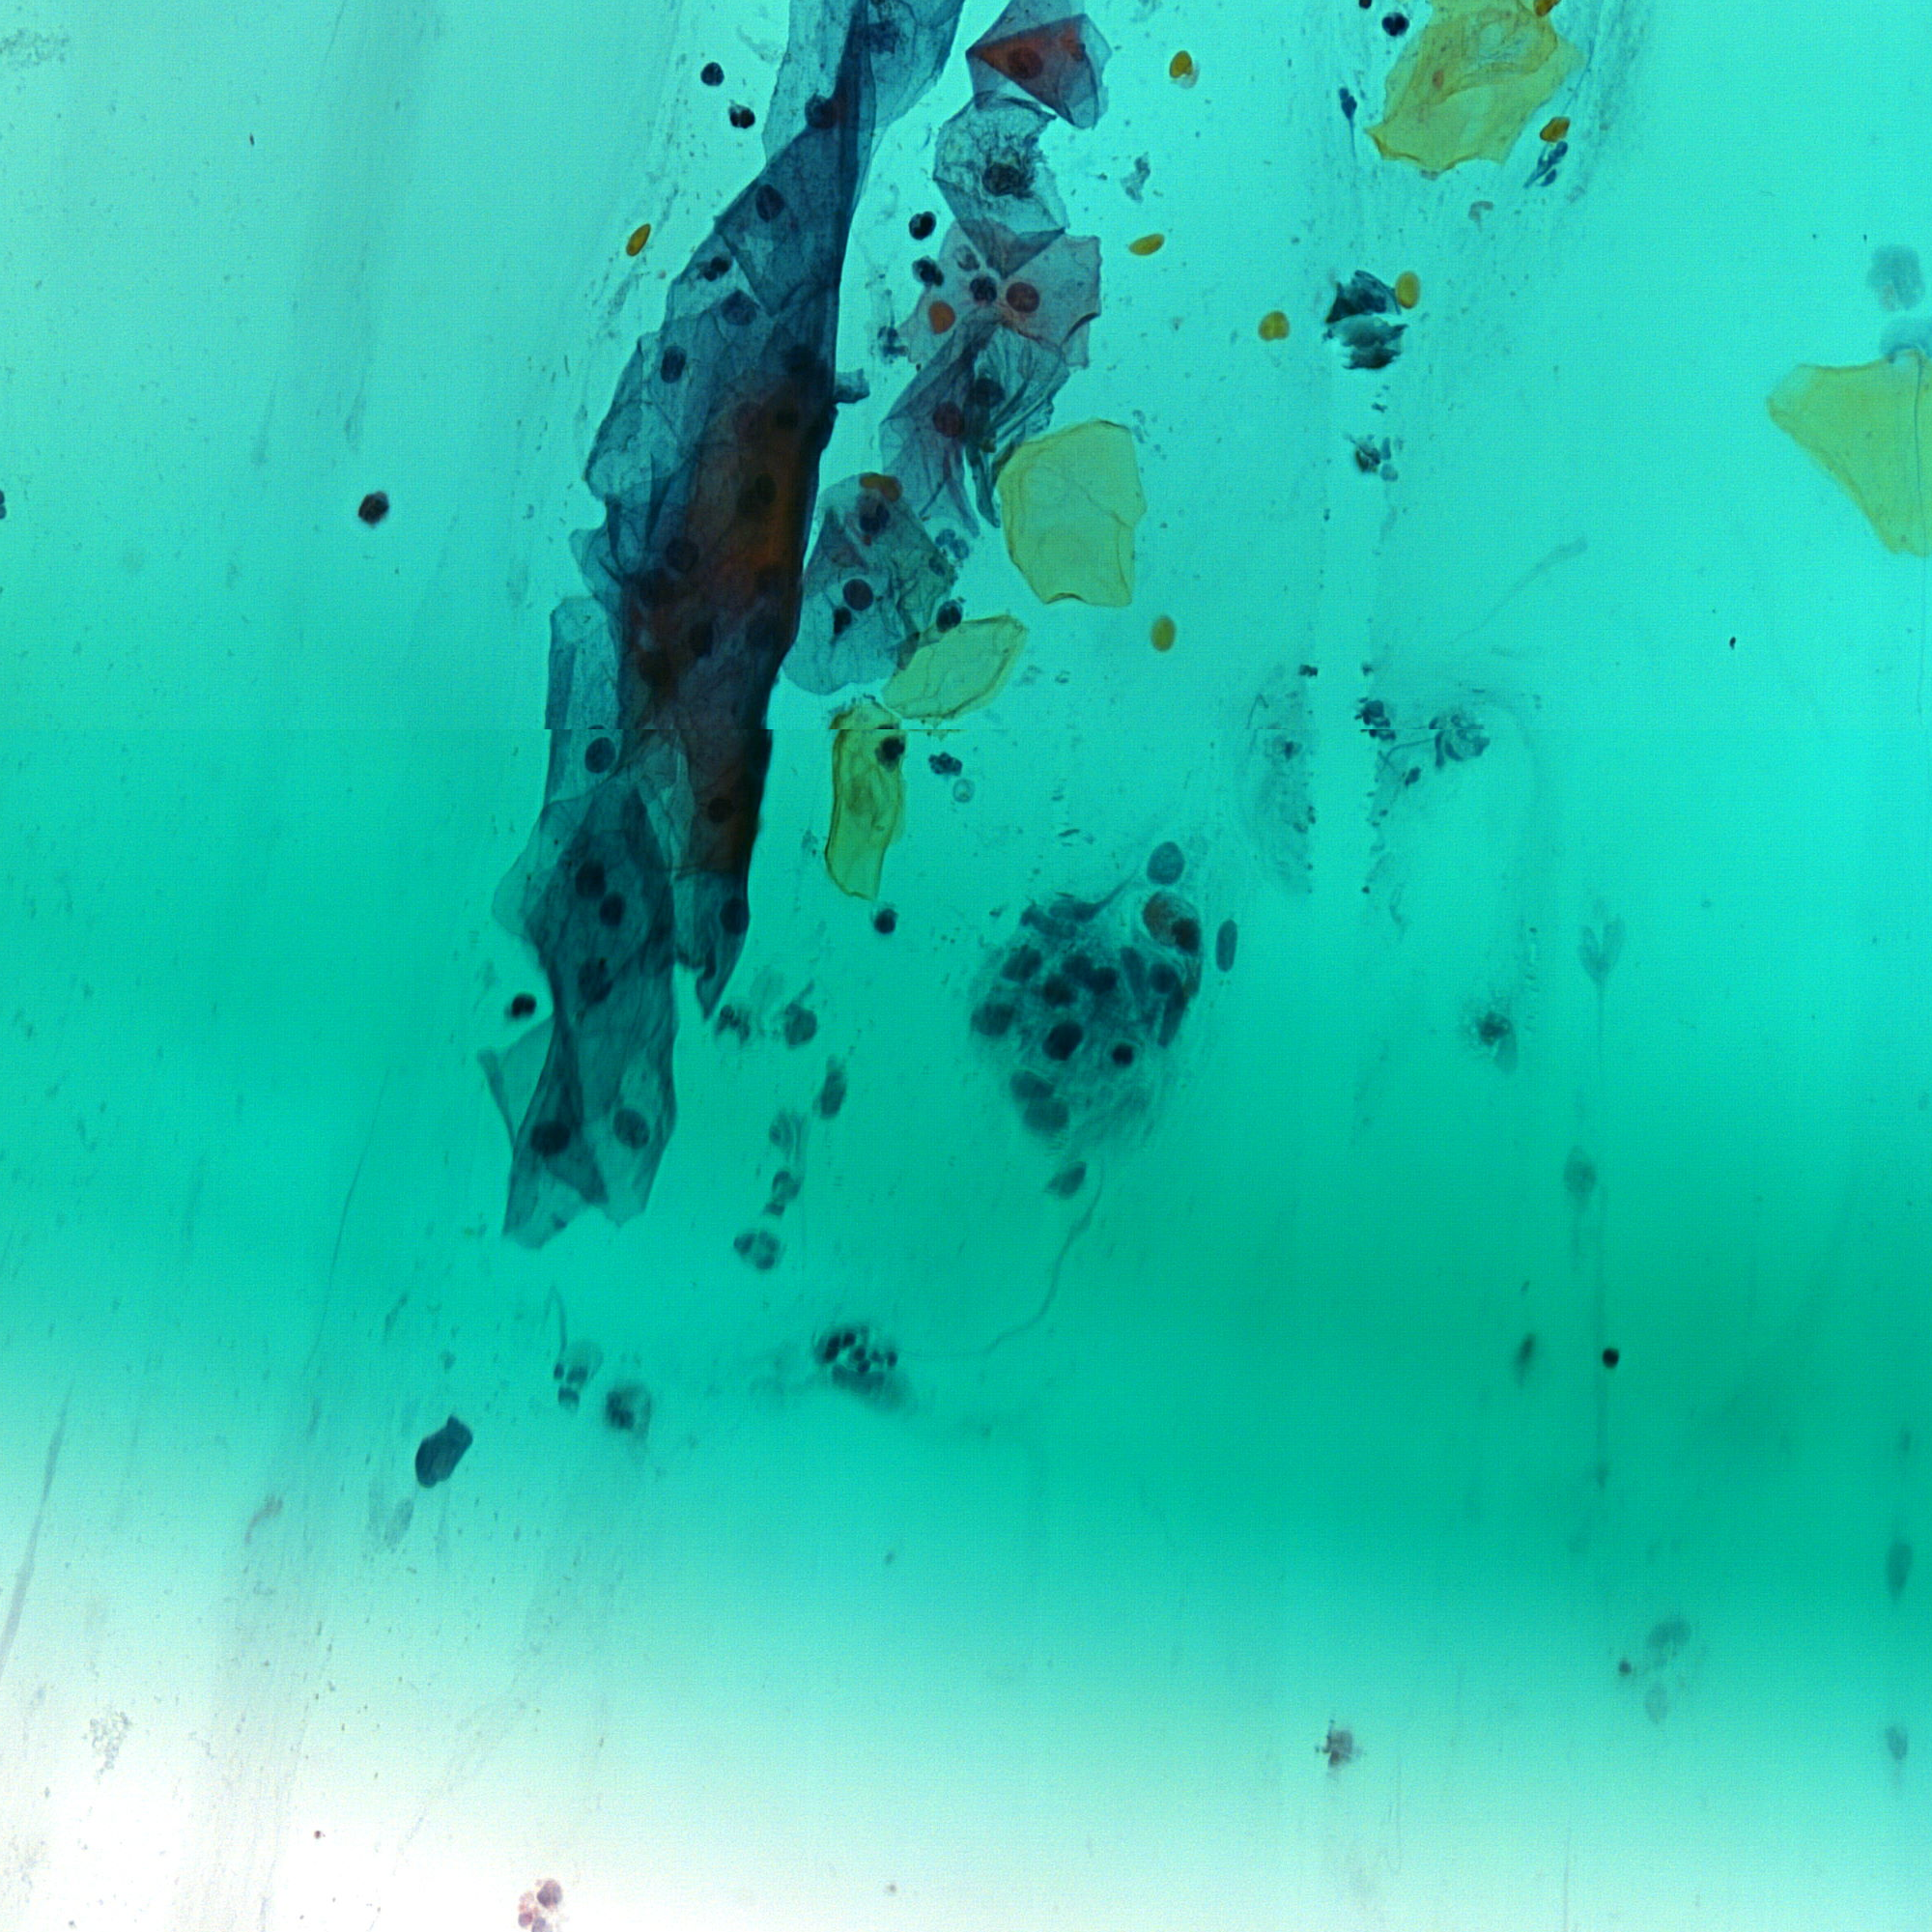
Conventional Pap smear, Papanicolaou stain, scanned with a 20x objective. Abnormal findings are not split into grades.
Screening result: no epithelial abnormality (NILM)